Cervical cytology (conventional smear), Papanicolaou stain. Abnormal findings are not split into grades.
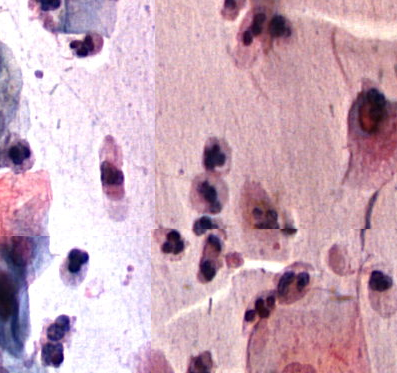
{"screening_result": "not interpretable"}